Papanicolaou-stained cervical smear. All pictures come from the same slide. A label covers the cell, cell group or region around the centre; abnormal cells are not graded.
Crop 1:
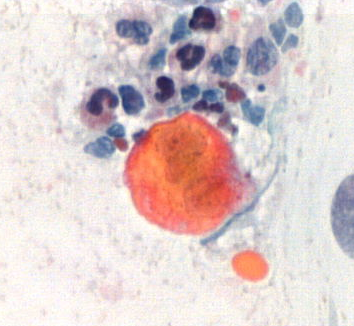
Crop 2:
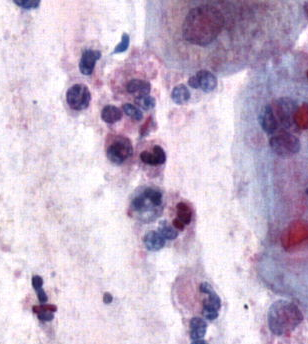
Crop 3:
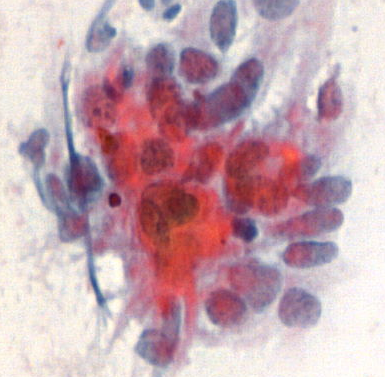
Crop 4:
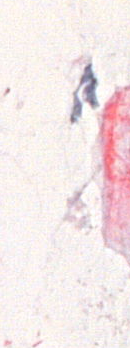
Crop 1: abnormal epithelial cells
Crop 2: not interpretable
Crop 3: abnormal epithelial cells
Crop 4: not interpretable